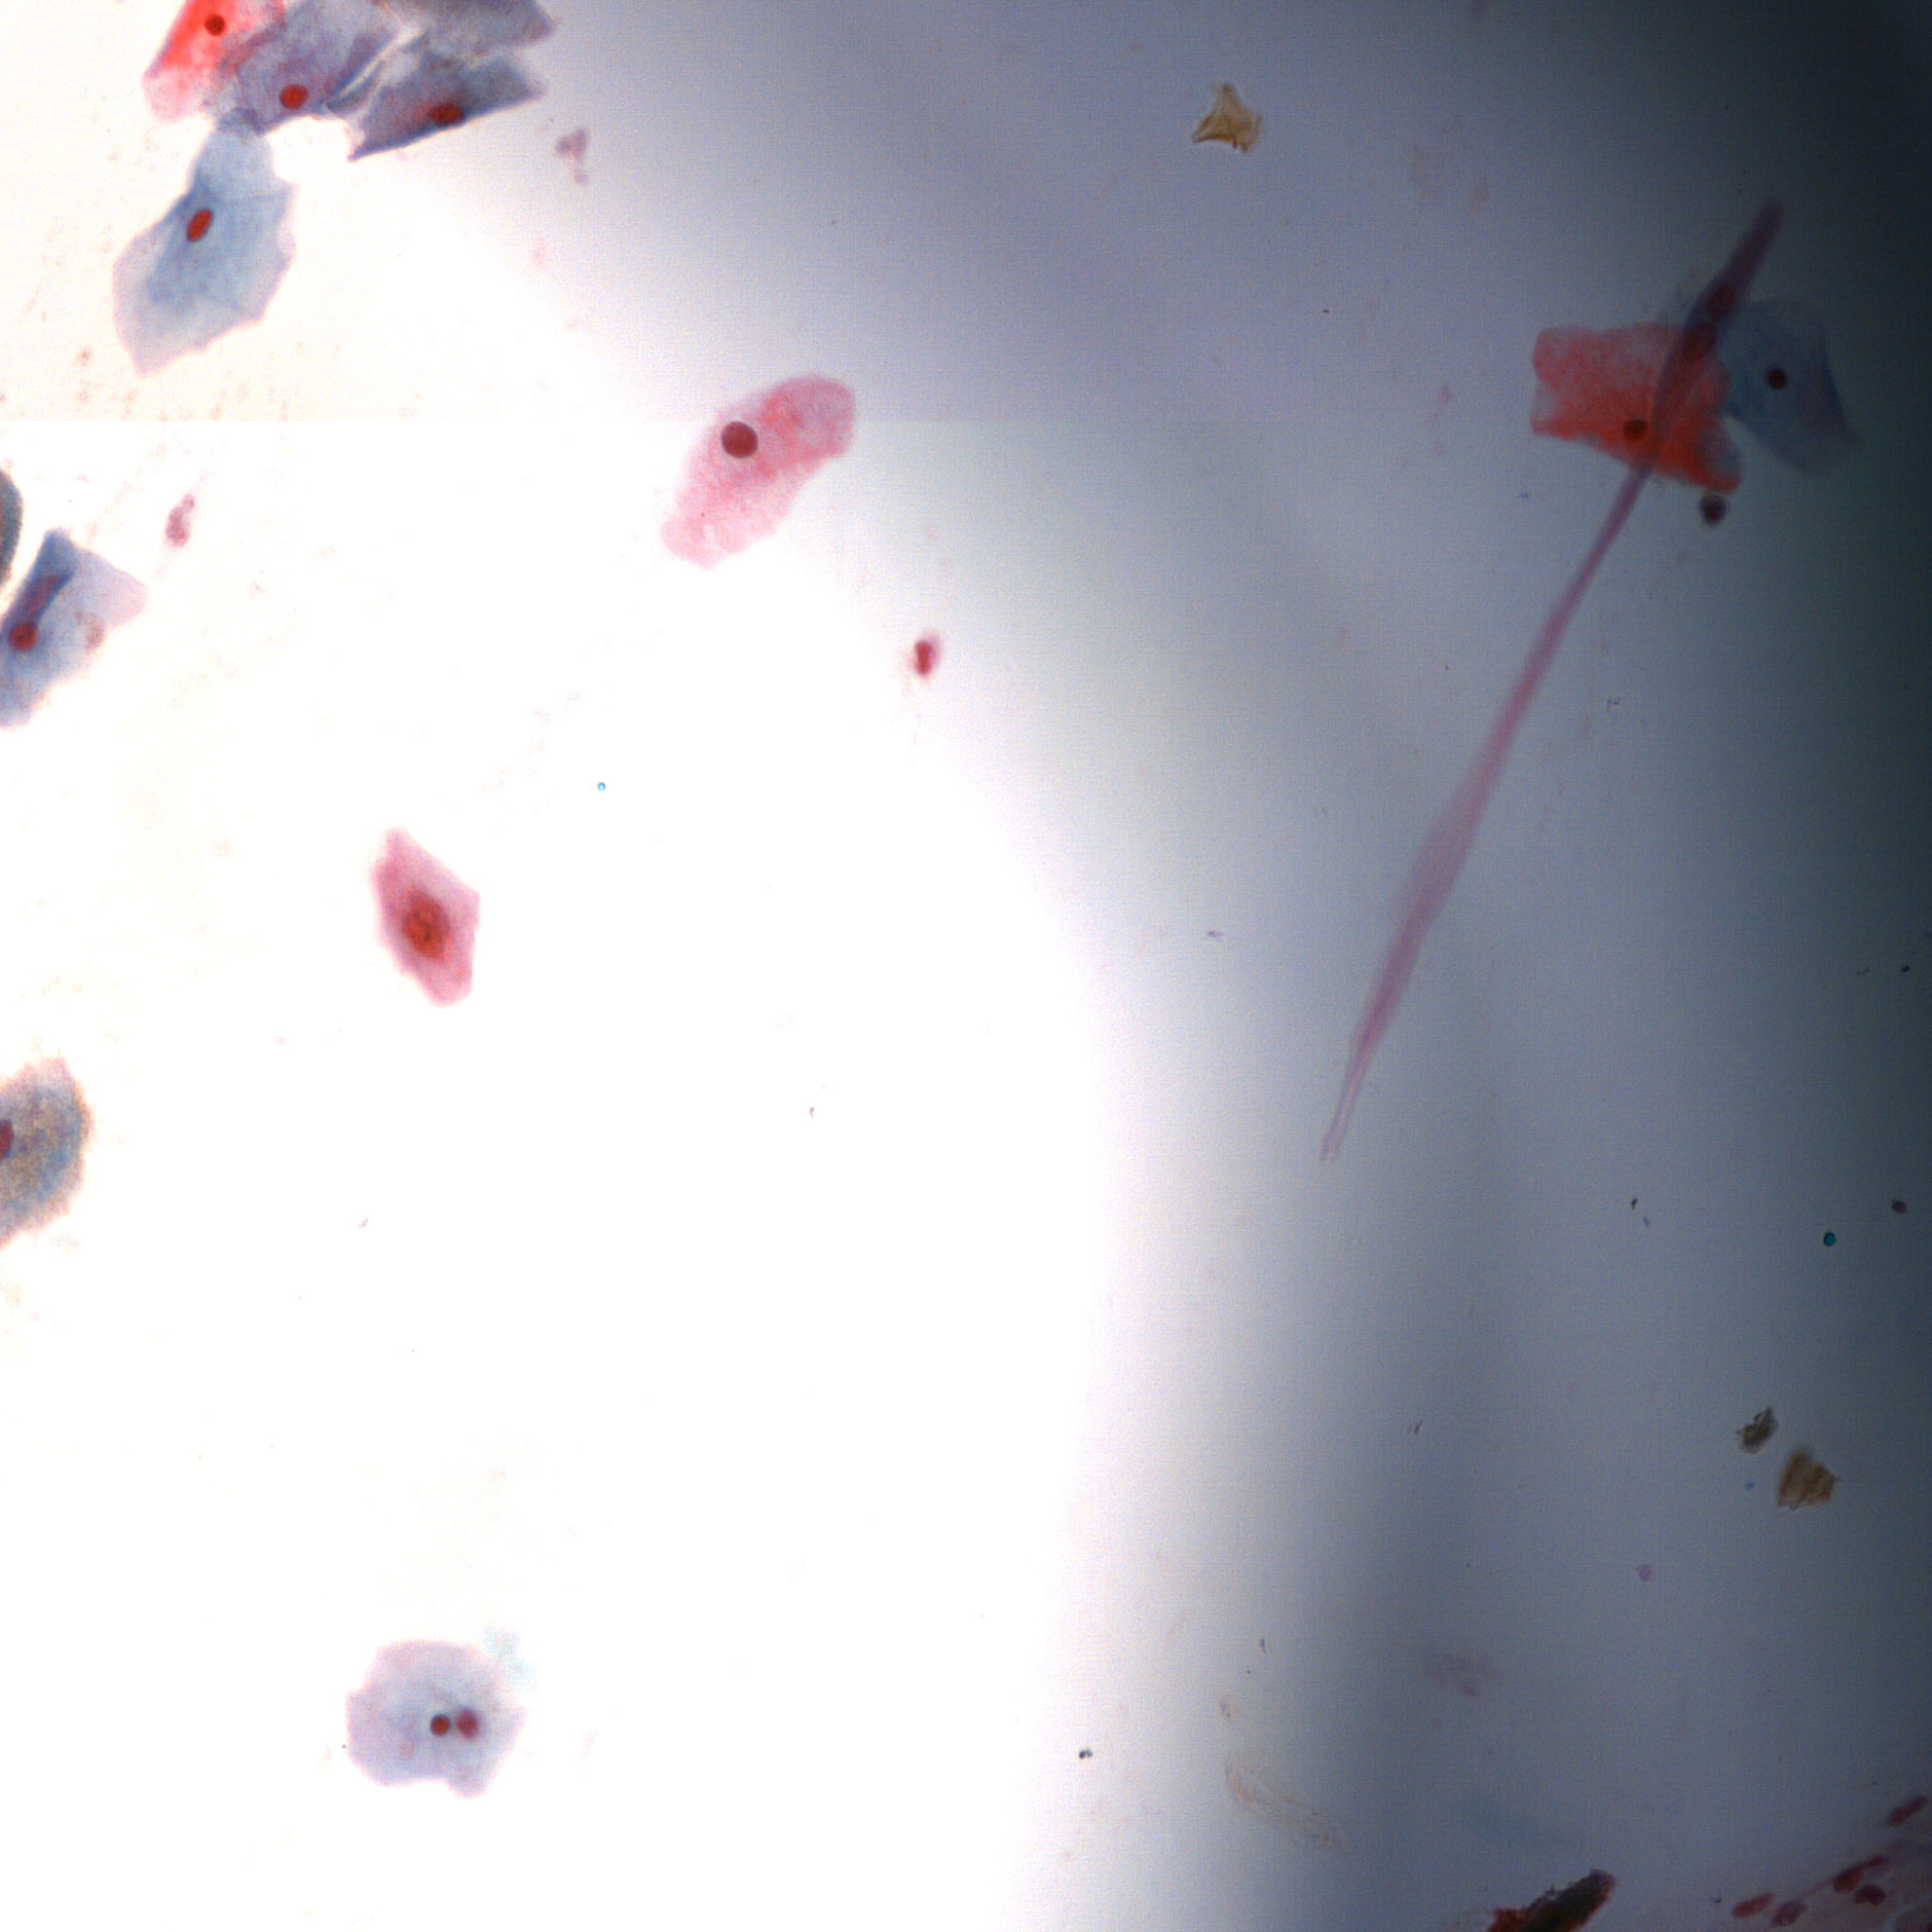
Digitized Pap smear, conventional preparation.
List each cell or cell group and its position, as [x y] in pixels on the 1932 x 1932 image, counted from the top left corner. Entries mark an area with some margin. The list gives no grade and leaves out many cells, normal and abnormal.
Negative for intraepithelial lesion or malignancy (NILM) at [197 257]
Negative for intraepithelial lesion or malignancy (NILM) at [1666 400]
Abnormal epithelial cells at [423 912]
Negative for intraepithelial lesion or malignancy (NILM) at [425 1714]